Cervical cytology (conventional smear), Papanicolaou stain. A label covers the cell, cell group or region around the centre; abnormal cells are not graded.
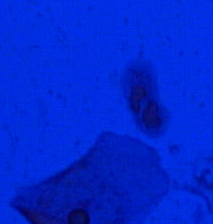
Interpretation: unsuitable for assessment.